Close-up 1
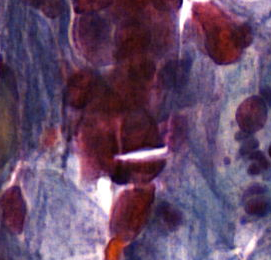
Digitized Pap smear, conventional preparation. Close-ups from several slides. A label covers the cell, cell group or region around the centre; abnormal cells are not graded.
Abnormal cells (epithelial cell abnormality).
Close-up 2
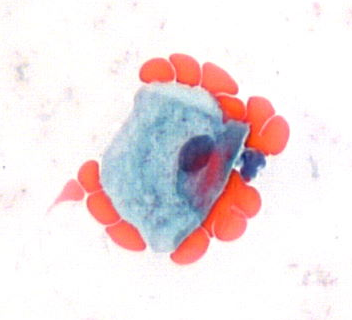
Read as negative for intraepithelial lesion or malignancy (NILM).
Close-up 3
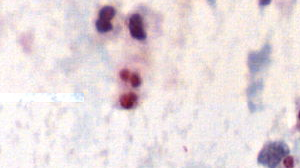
Seen here: not interpretable.